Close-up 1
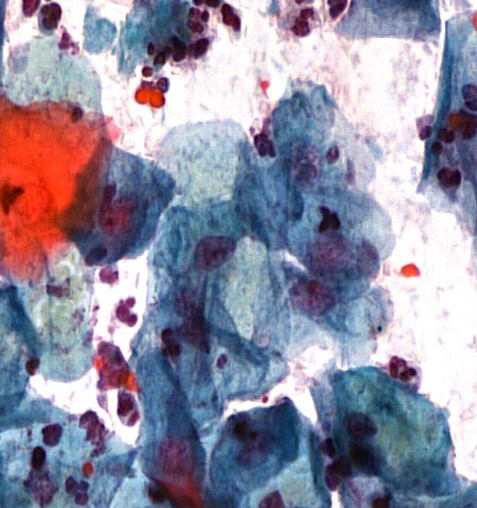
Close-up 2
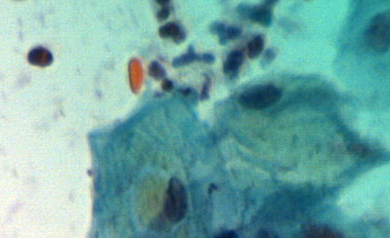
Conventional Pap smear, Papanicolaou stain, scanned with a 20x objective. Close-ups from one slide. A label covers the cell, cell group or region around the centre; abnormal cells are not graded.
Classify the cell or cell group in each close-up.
Close-up 1: abnormal epithelial cells
Close-up 2: normal, NILM